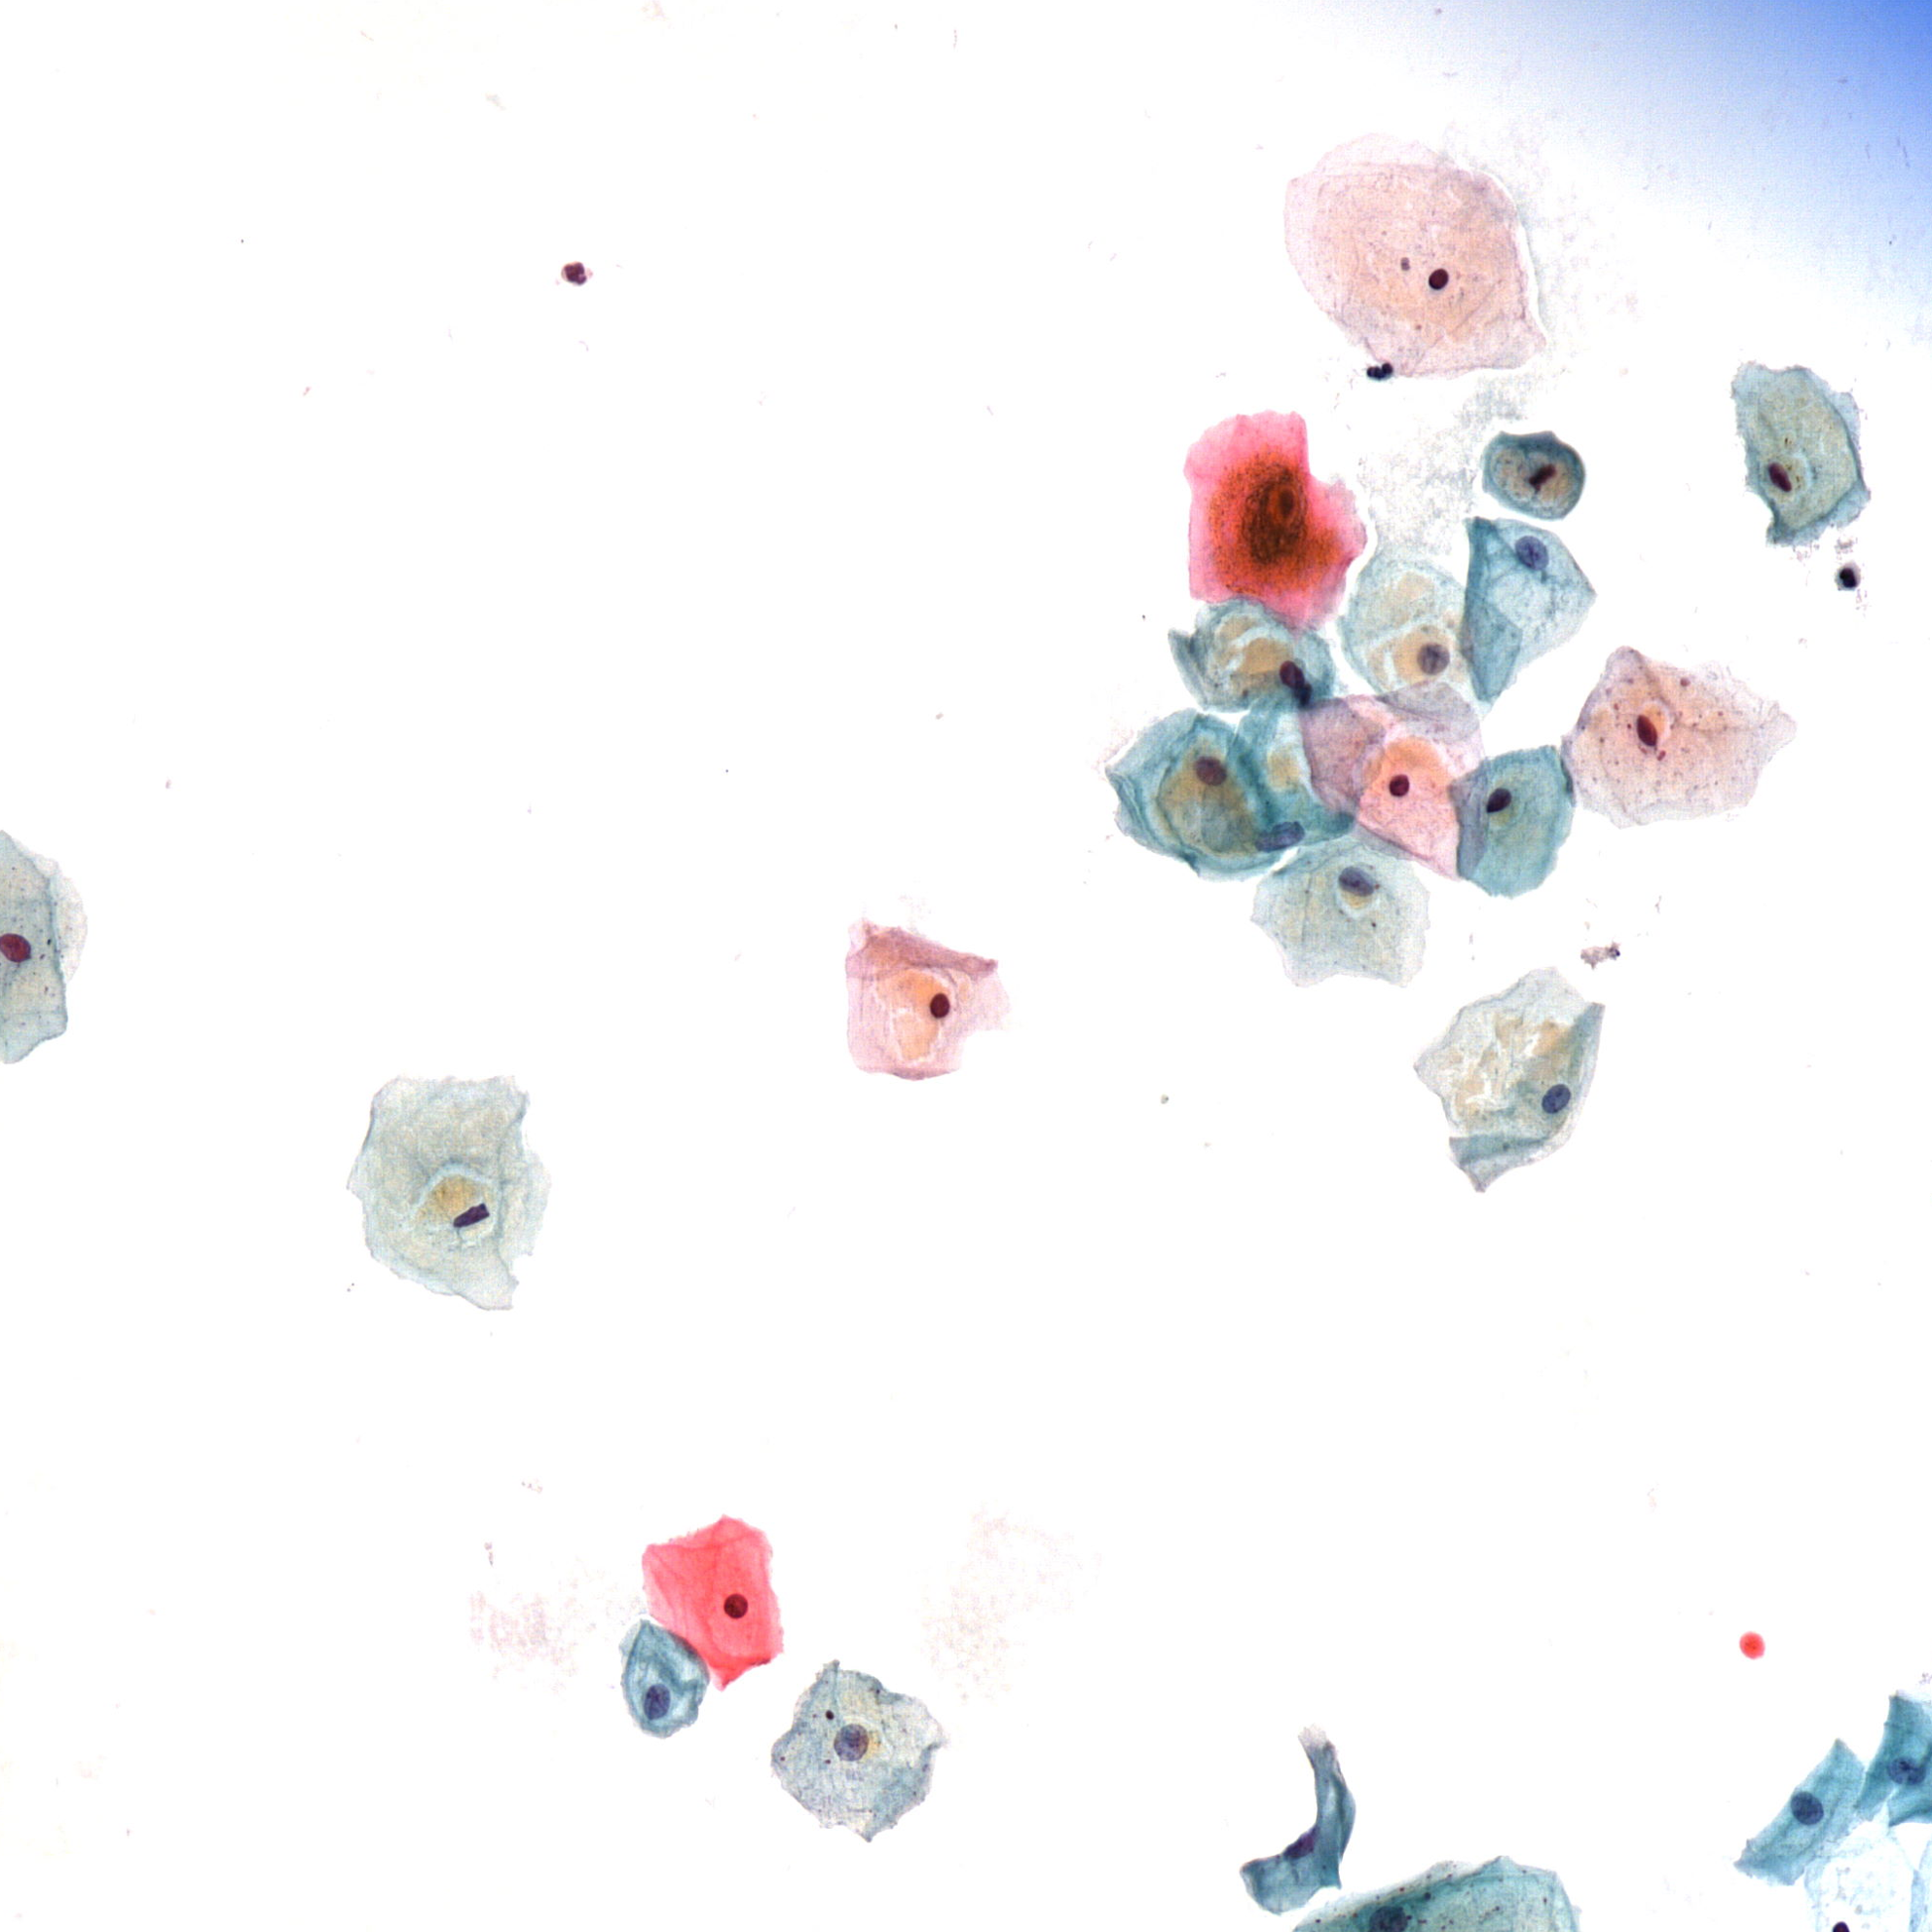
Digitized Pap smear, conventional preparation.
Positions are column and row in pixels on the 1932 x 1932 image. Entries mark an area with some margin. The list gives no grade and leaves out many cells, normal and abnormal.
- column 1442, row 275: normal, NILM
- column 1804, row 454: normal, NILM
- column 1534, row 475: normal, NILM
- column 1524, row 609: normal, NILM
- column 1674, row 728: normal, NILM
- column 1228, row 794: normal, NILM
- column 1510, row 819: normal, NILM
- column 927, row 1007: normal, NILM
- column 857, row 1751: normal, NILM